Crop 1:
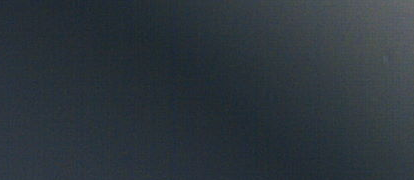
Digitized Pap smear, conventional preparation.
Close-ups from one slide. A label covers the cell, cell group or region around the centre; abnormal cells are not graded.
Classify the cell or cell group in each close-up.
Seen here: unsuitable for assessment.
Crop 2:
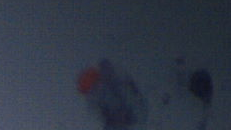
Interpretation: unsuitable for assessment.
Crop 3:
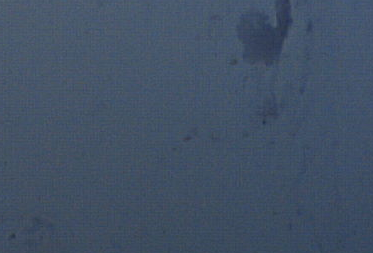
Interpretation: unsuitable for assessment.